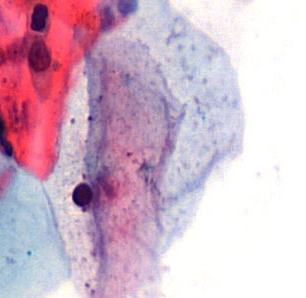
Conventional Pap smear, Papanicolaou stain, scanned with a 20x objective.
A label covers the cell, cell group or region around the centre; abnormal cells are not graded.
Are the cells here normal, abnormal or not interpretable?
Read as no epithelial abnormality (NILM).